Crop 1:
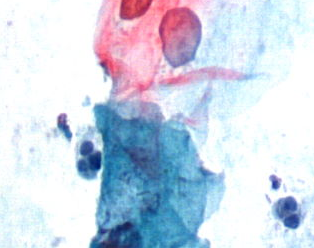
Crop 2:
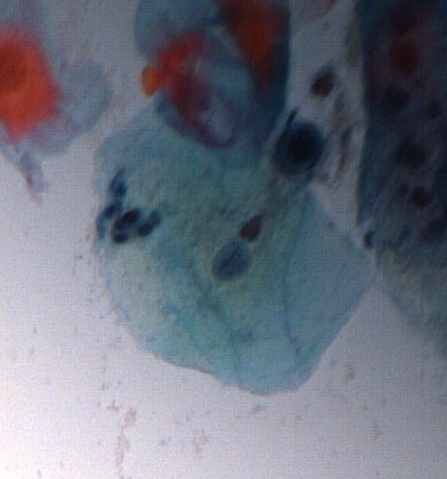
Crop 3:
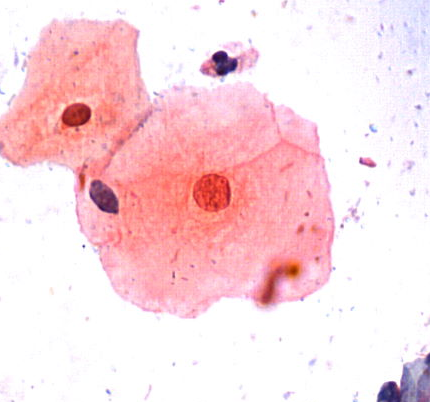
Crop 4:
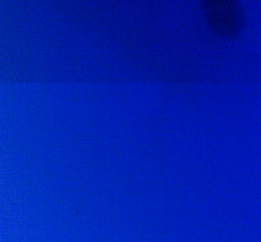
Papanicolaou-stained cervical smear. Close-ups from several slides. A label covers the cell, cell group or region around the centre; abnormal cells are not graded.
Crop 1: unsuitable for assessment
Crop 2: normal cells (NILM)
Crop 3: normal cells (NILM)
Crop 4: unsuitable for assessment